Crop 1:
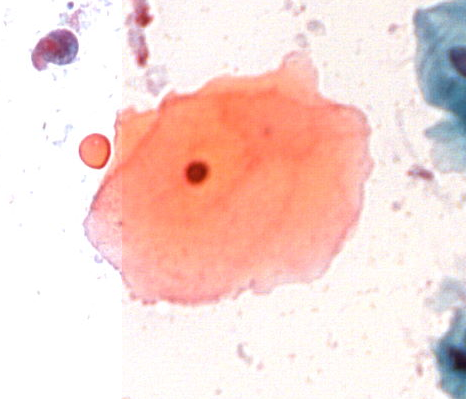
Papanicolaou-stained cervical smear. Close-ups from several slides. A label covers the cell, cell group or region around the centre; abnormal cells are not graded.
{"screening_result": "normal cells (NILM)"}
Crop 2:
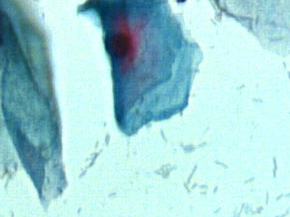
{"screening_result": "not interpretable"}
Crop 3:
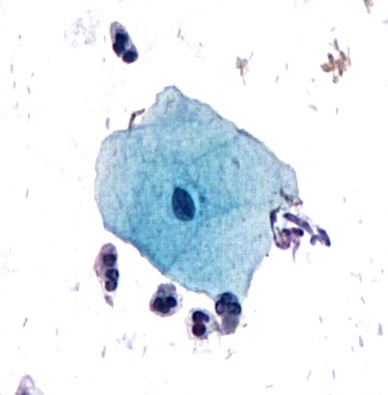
{"screening_result": "normal cells (NILM)"}
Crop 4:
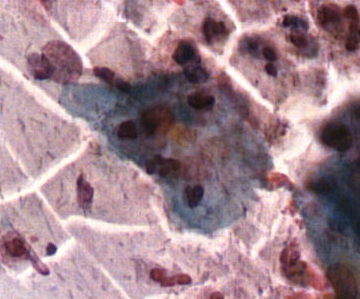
{"screening_result": "not interpretable"}
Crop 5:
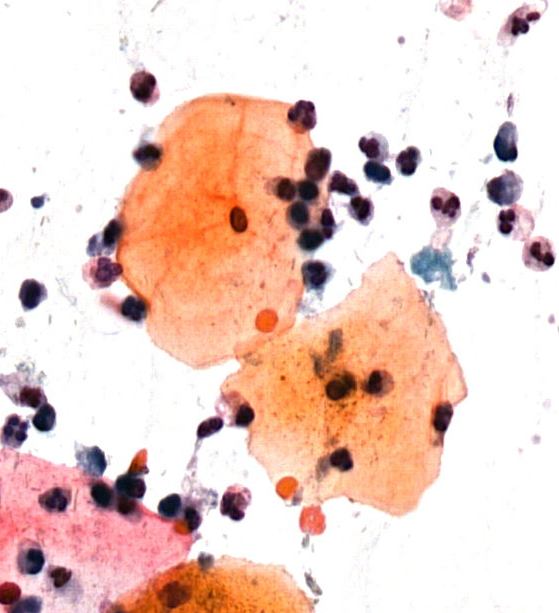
{"screening_result": "normal cells (NILM)"}
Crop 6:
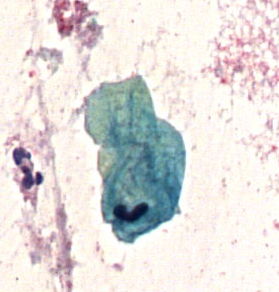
{"screening_result": "normal cells (NILM)"}